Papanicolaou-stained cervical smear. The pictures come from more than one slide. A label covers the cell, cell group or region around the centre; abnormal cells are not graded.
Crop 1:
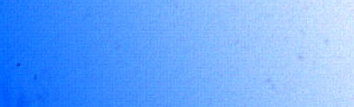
Seen here: not suitable for evaluation.
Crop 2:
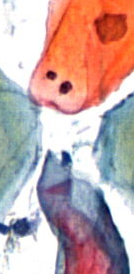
Seen here: not suitable for evaluation.
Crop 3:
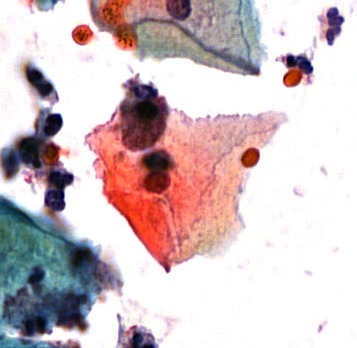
Seen here: negative for intraepithelial lesion or malignancy (NILM).
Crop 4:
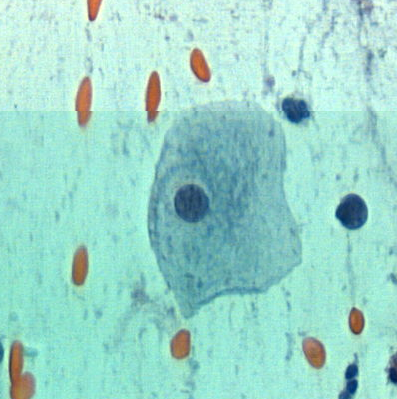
Classified as negative for intraepithelial lesion or malignancy (NILM).
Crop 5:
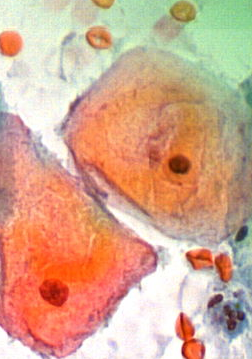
Read as negative for intraepithelial lesion or malignancy (NILM).